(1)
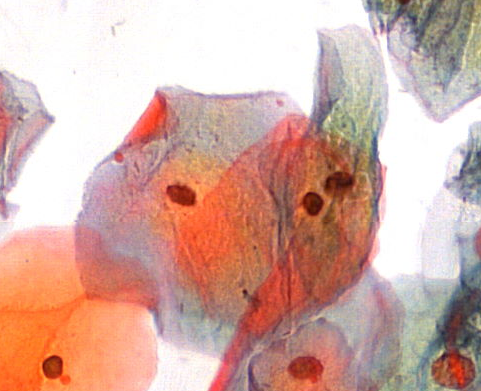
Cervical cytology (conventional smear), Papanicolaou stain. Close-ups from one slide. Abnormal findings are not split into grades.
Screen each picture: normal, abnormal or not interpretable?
Negative for intraepithelial lesion or malignancy (NILM).
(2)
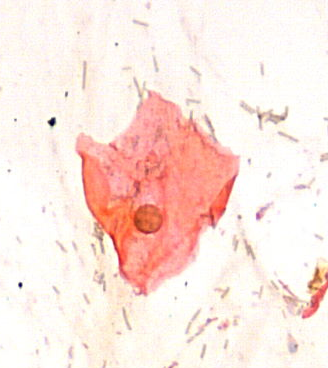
Seen here: negative for intraepithelial lesion or malignancy (NILM).
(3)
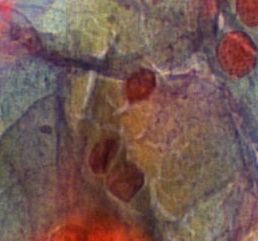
Negative for intraepithelial lesion or malignancy (NILM).
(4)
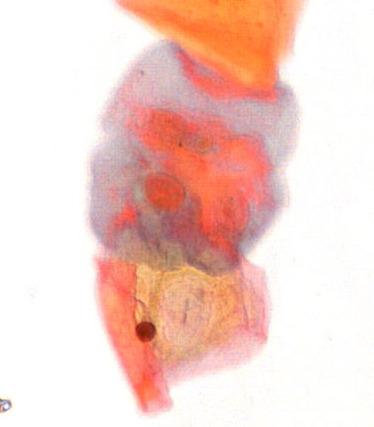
Seen here: negative for intraepithelial lesion or malignancy (NILM).
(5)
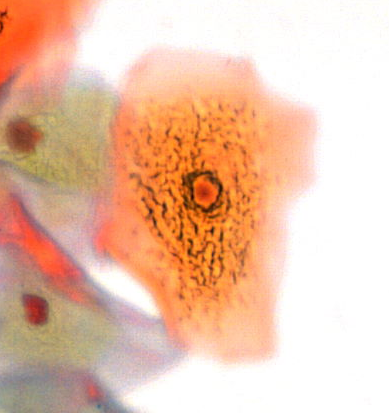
Interpretation: negative for intraepithelial lesion or malignancy (NILM).
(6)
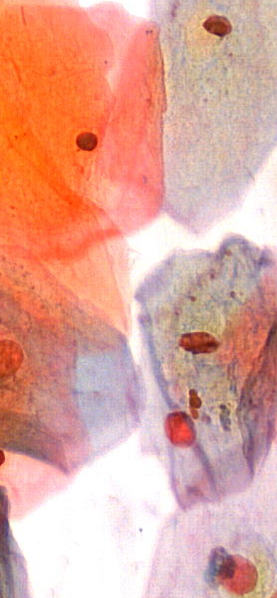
Read as negative for intraepithelial lesion or malignancy (NILM).